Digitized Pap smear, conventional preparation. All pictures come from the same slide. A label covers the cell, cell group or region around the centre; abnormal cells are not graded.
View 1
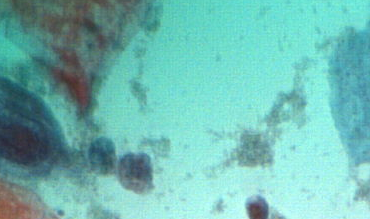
Interpretation: abnormal epithelial cells.
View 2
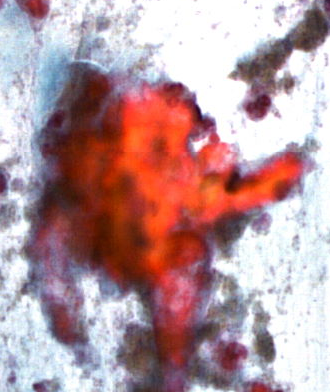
Seen here: not interpretable.
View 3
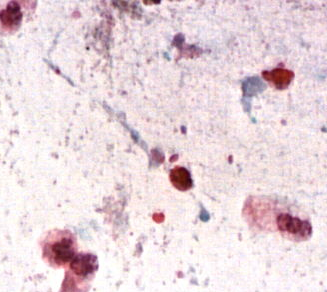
Seen here: not interpretable.
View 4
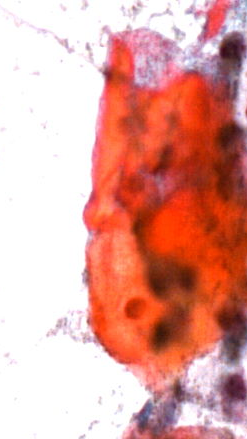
Not interpretable.
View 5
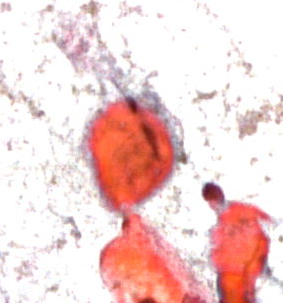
Seen here: not interpretable.
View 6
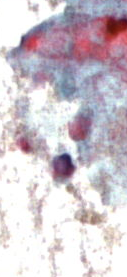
Seen here: not interpretable.